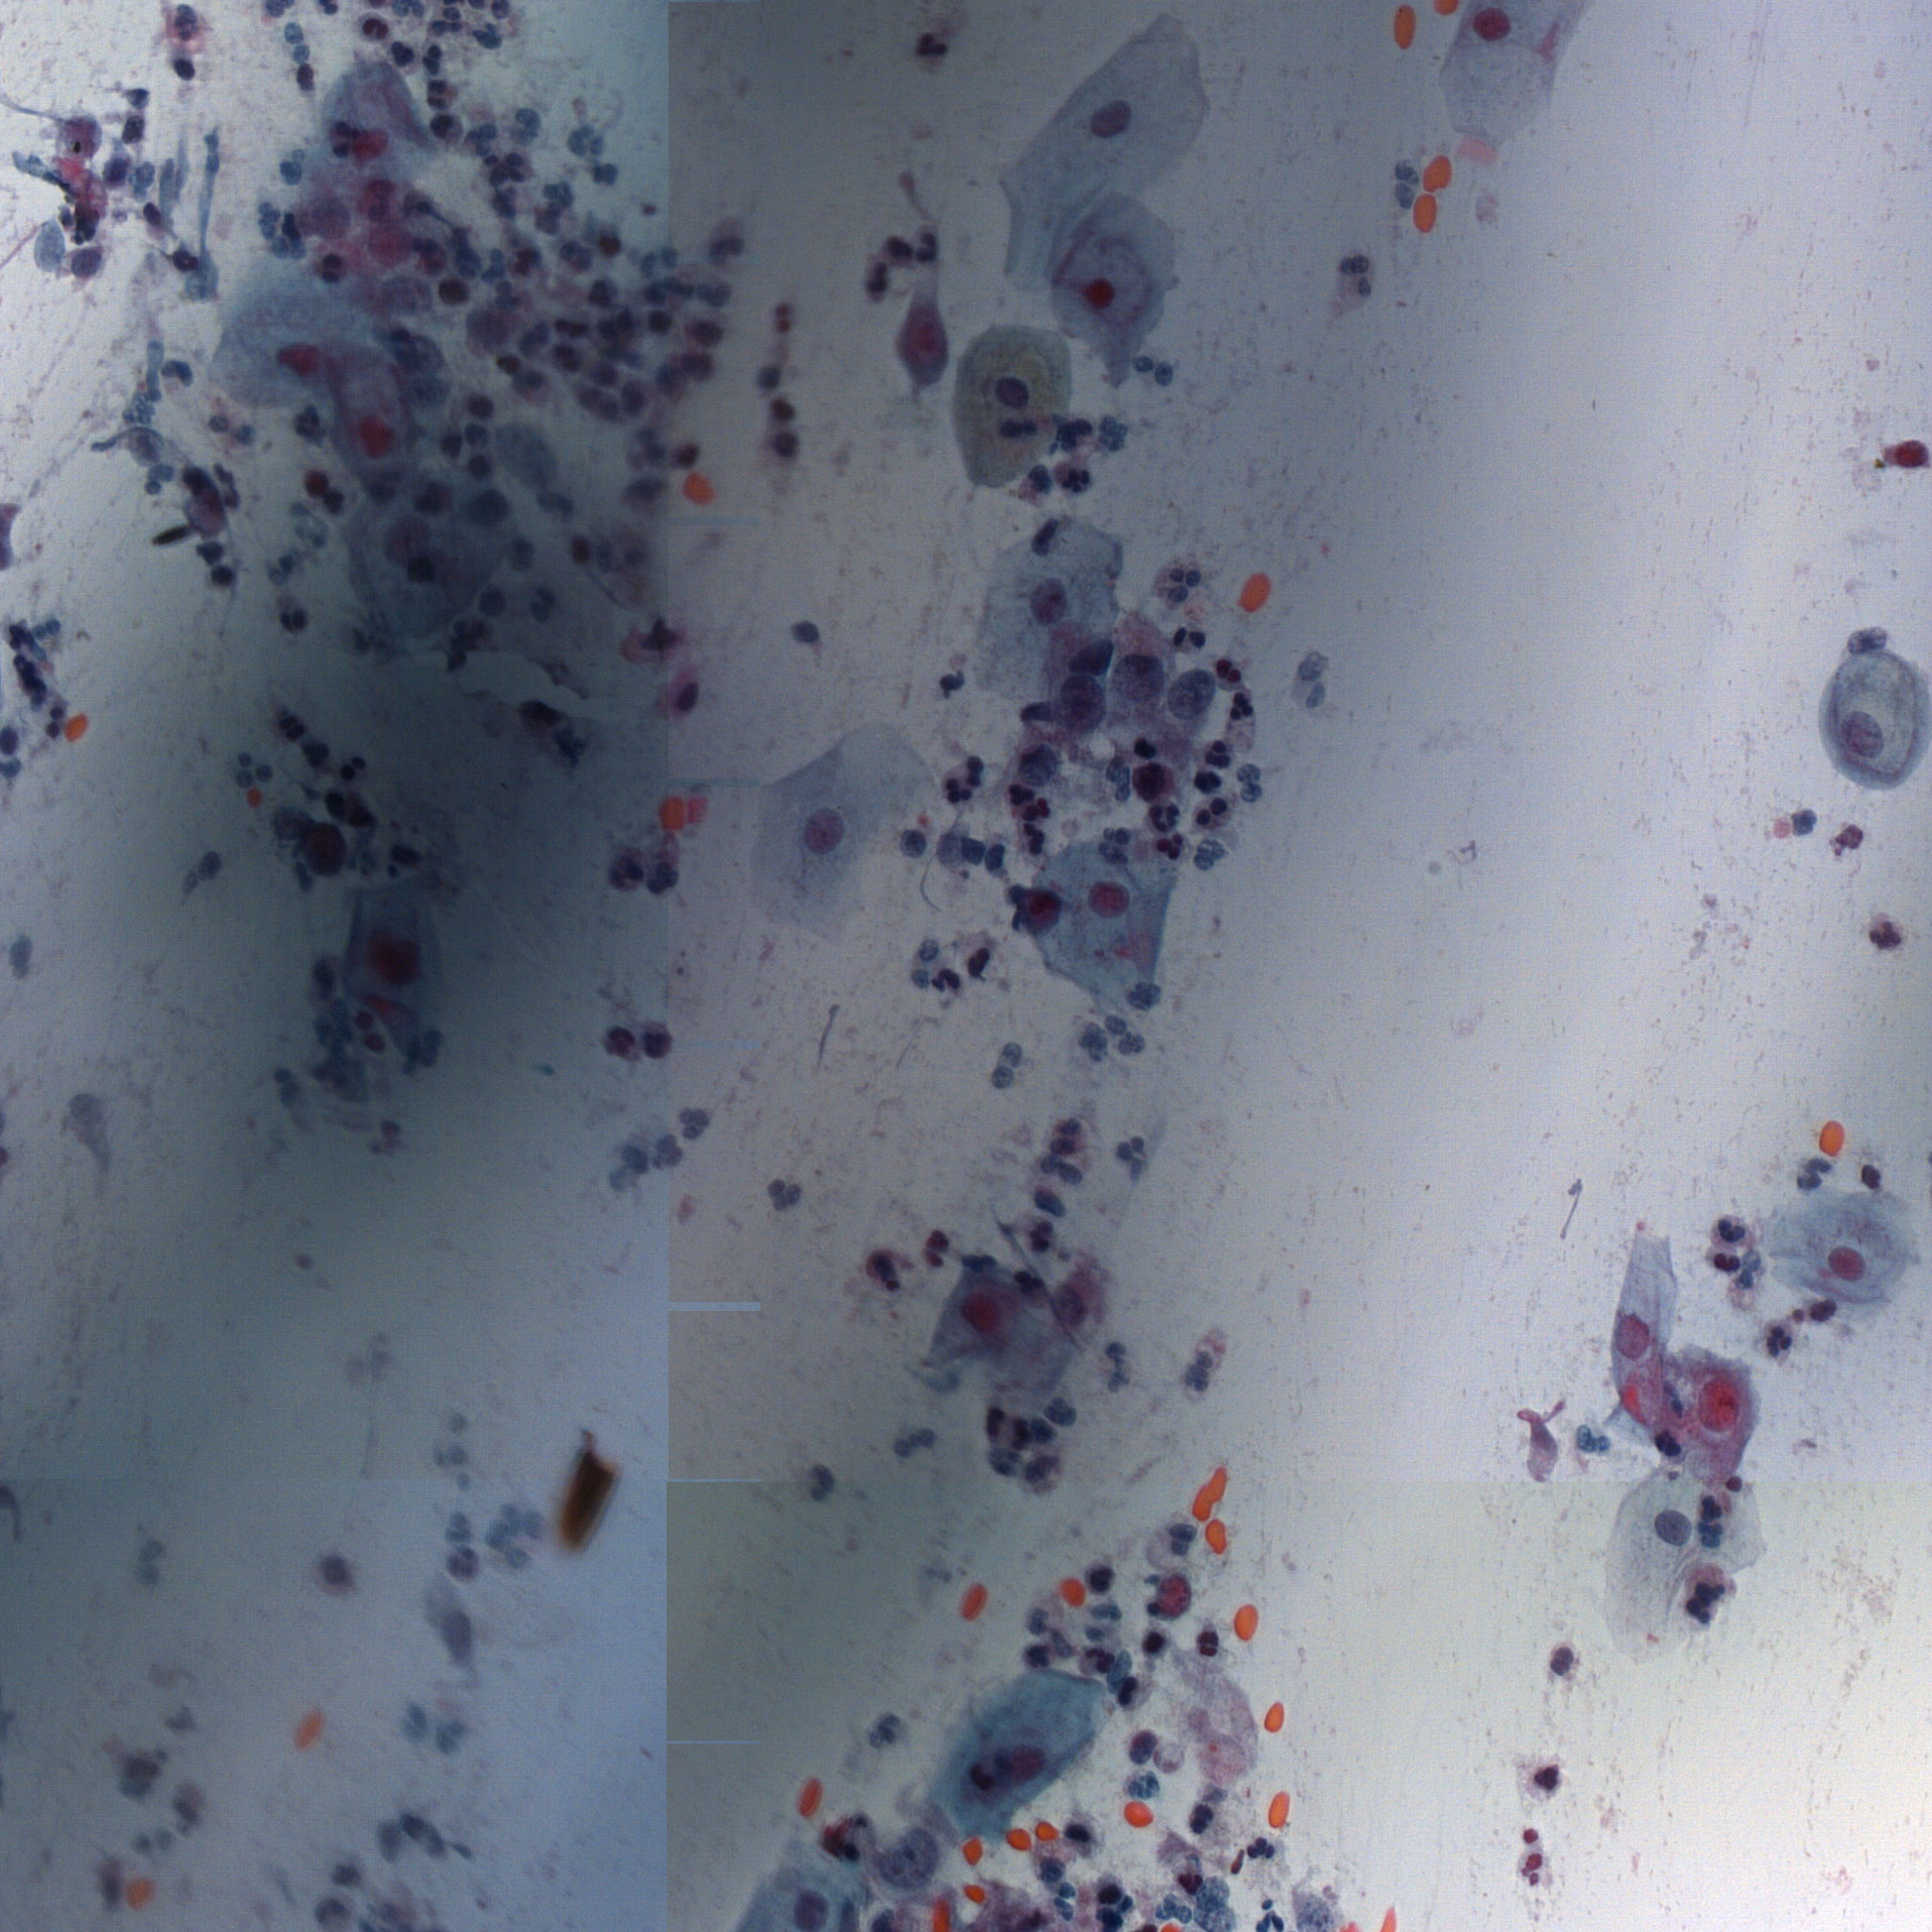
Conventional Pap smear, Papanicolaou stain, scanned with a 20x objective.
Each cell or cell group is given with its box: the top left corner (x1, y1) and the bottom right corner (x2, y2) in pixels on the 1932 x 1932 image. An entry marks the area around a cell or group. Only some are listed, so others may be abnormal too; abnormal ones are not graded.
Normal, NILM at x1=924, y1=69, x2=1210, y2=371
Normal, NILM at x1=136, y1=182, x2=429, y2=488
Normal, NILM at x1=895, y1=453, x2=1182, y2=741
Abnormal cells (epithelial cell abnormality) at x1=787, y1=1577, x2=1192, y2=1931